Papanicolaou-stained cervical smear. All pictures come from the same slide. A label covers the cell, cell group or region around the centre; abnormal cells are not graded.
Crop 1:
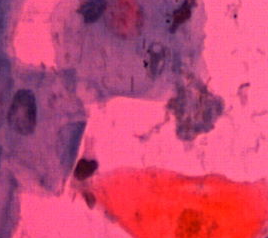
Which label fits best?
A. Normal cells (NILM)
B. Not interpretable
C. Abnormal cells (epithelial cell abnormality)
B. Not interpretable
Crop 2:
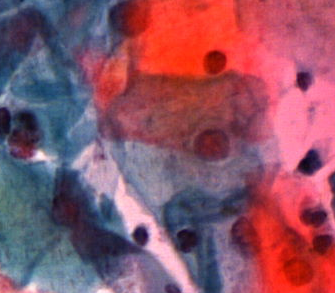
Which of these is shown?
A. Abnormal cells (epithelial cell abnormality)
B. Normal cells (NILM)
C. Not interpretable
B. Normal cells (NILM)
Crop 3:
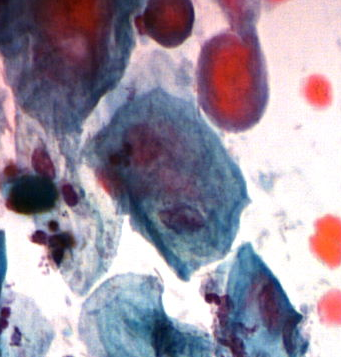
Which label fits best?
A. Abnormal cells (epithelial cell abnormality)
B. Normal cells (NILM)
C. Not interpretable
A. Abnormal cells (epithelial cell abnormality)